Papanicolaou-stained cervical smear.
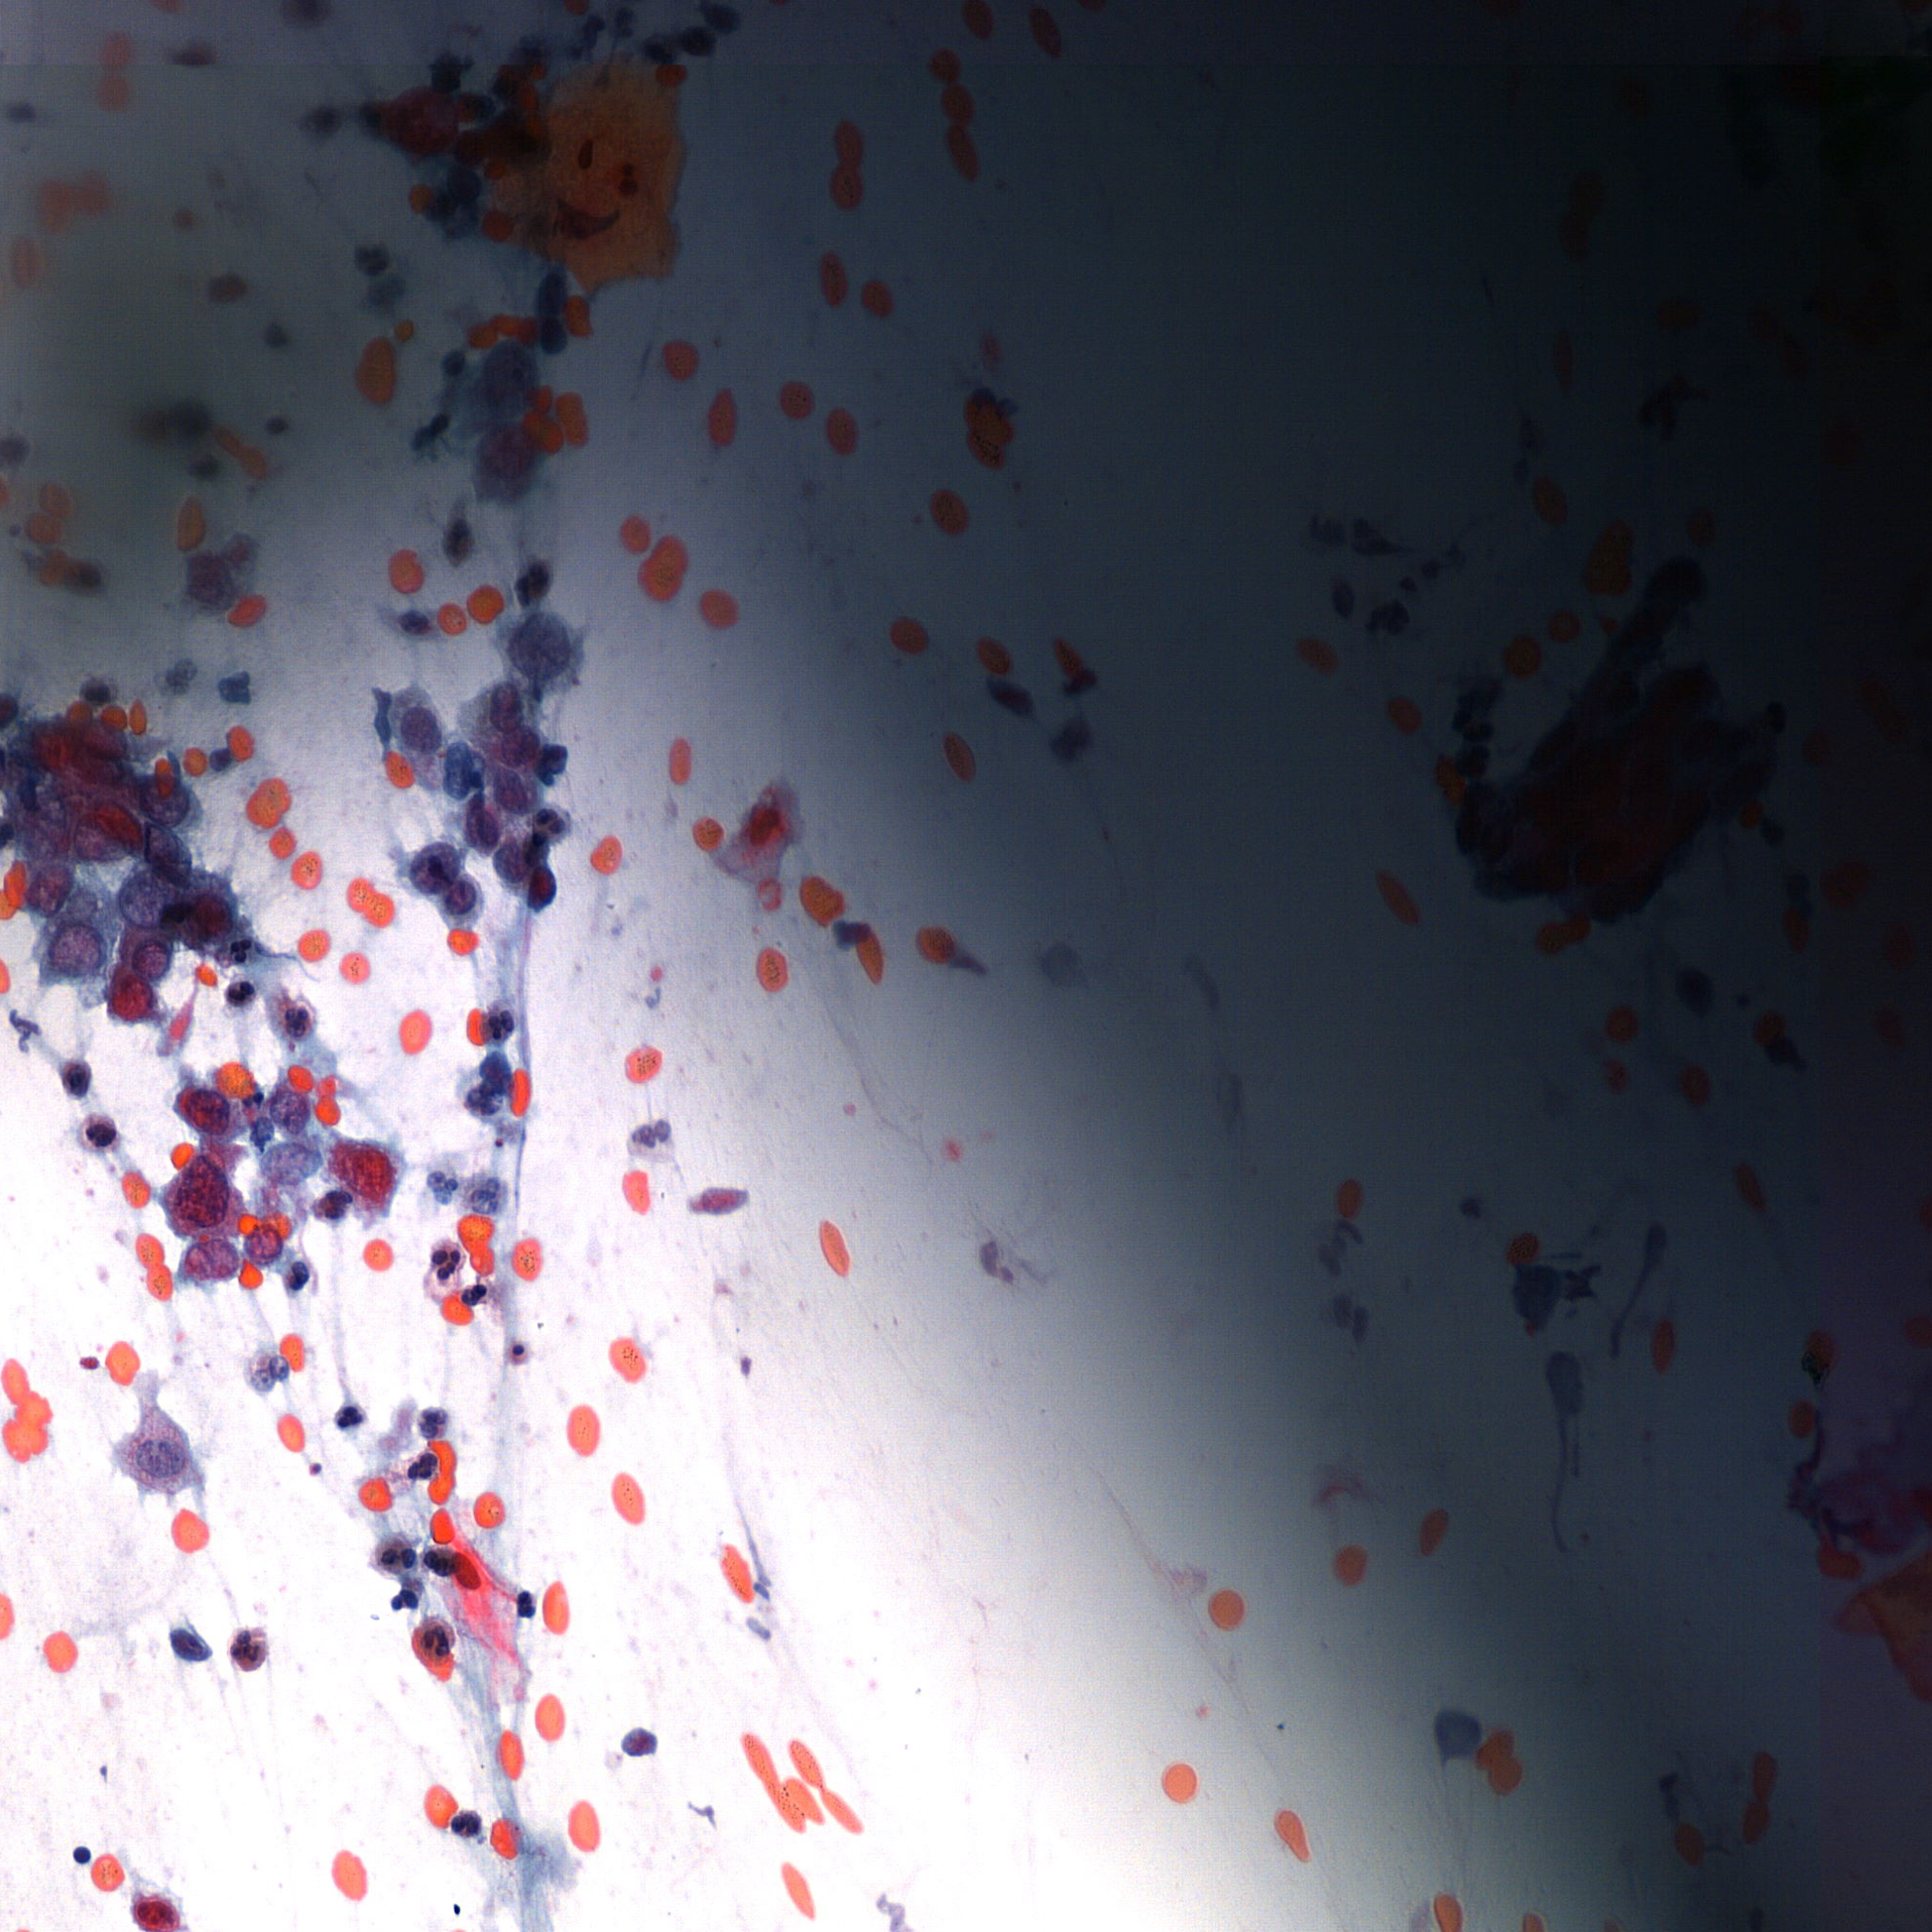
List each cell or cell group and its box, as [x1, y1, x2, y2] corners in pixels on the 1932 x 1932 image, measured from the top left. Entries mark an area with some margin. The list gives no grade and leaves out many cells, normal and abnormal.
Abnormal epithelial cells at [403, 501, 724, 778]
No epithelial abnormality (NILM) at [319, 621, 526, 832]
Abnormal epithelial cells at [0, 785, 253, 1106]